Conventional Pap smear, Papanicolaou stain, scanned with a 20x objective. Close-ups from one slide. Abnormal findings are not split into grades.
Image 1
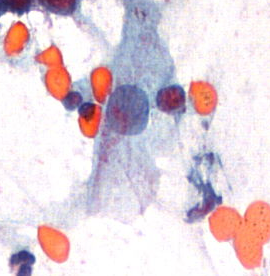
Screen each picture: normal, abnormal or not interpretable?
Interpretation: epithelial cell abnormality.
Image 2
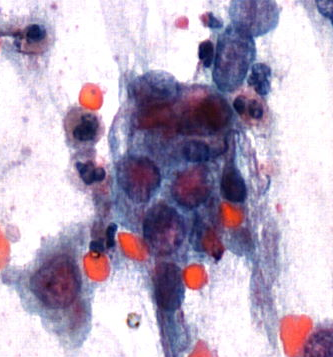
Interpretation: epithelial cell abnormality.
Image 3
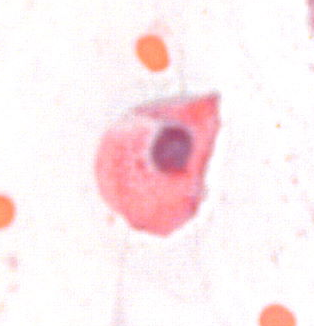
Interpretation: no epithelial abnormality (NILM).
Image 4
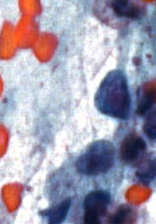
Read as epithelial cell abnormality.
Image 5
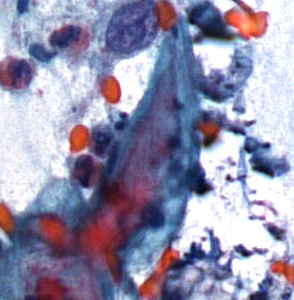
Interpretation: epithelial cell abnormality.